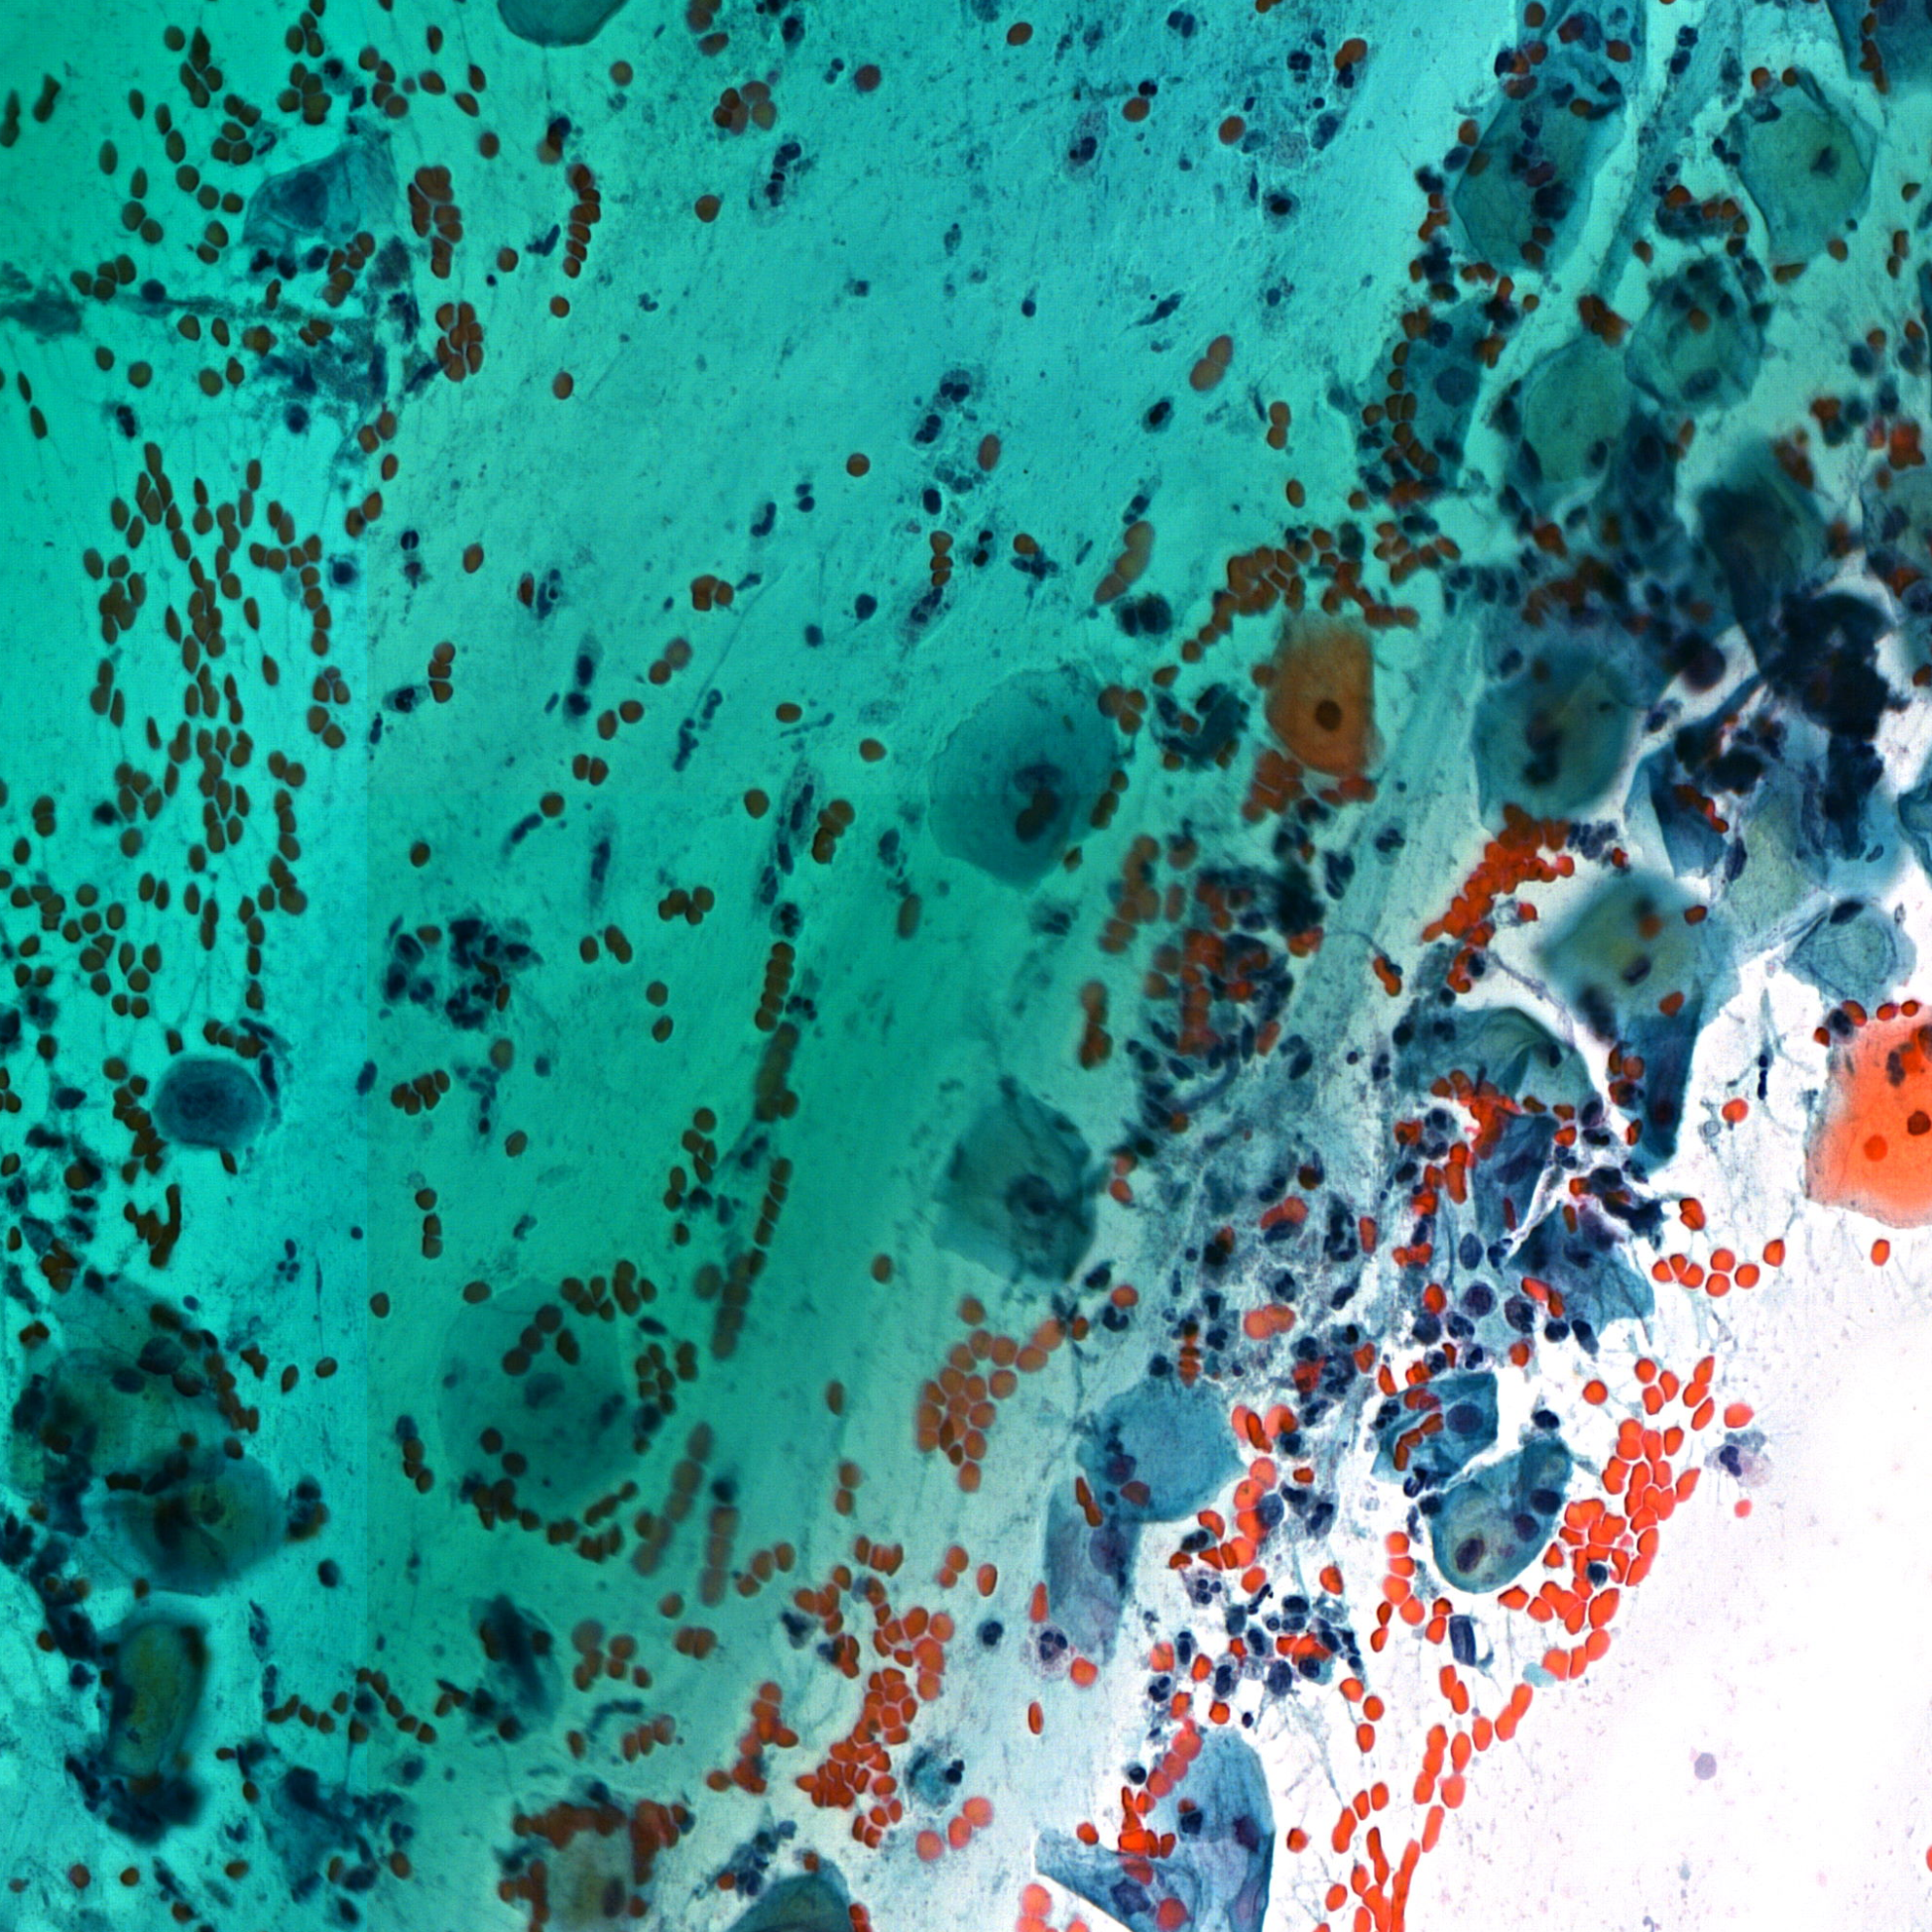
Papanicolaou-stained cervical smear.
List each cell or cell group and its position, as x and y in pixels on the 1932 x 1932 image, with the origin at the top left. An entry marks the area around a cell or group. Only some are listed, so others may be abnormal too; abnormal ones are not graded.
- x=1896, y=197: normal cells (NILM)
- x=1164, y=310: not interpretable
- x=1112, y=620: not interpretable
- x=1872, y=1133: normal cells (NILM)
- x=1195, y=1806: normal cells (NILM)